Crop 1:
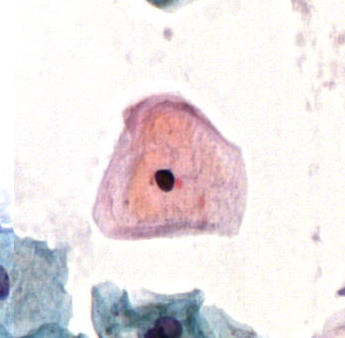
Papanicolaou-stained cervical smear.
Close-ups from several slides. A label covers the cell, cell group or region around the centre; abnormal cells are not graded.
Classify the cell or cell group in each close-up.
Seen here: normal, NILM.
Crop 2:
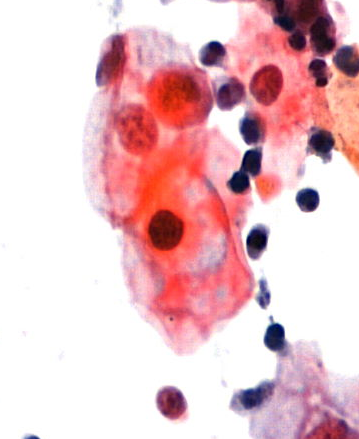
Classified as abnormal epithelial cells.
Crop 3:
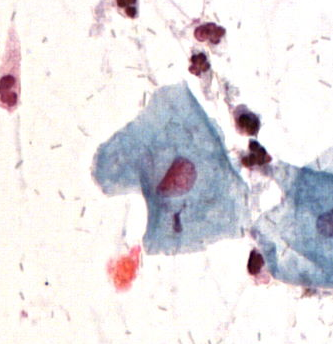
Classified as normal, NILM.
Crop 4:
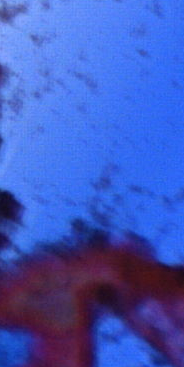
Classified as unsuitable for assessment.
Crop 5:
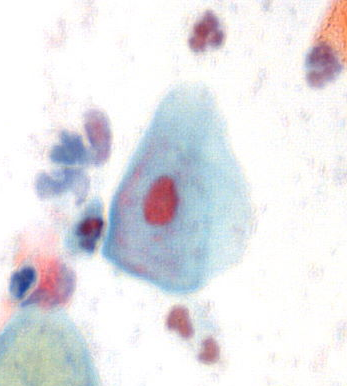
Classified as unsuitable for assessment.